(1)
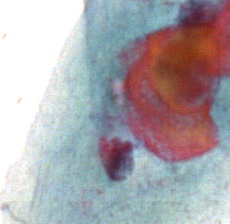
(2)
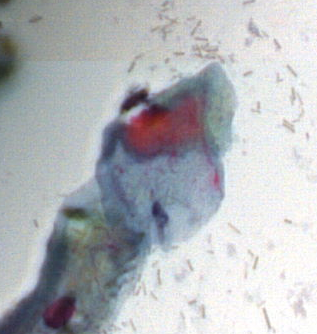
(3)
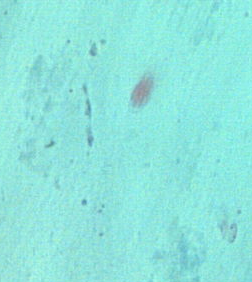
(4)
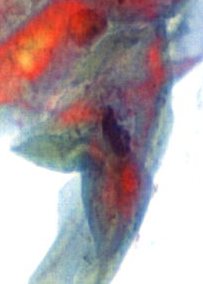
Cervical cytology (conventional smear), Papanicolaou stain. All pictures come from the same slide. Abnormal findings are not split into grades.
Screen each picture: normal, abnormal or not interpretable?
Image 1: not suitable for evaluation
Image 2: not suitable for evaluation
Image 3: not suitable for evaluation
Image 4: normal, NILM